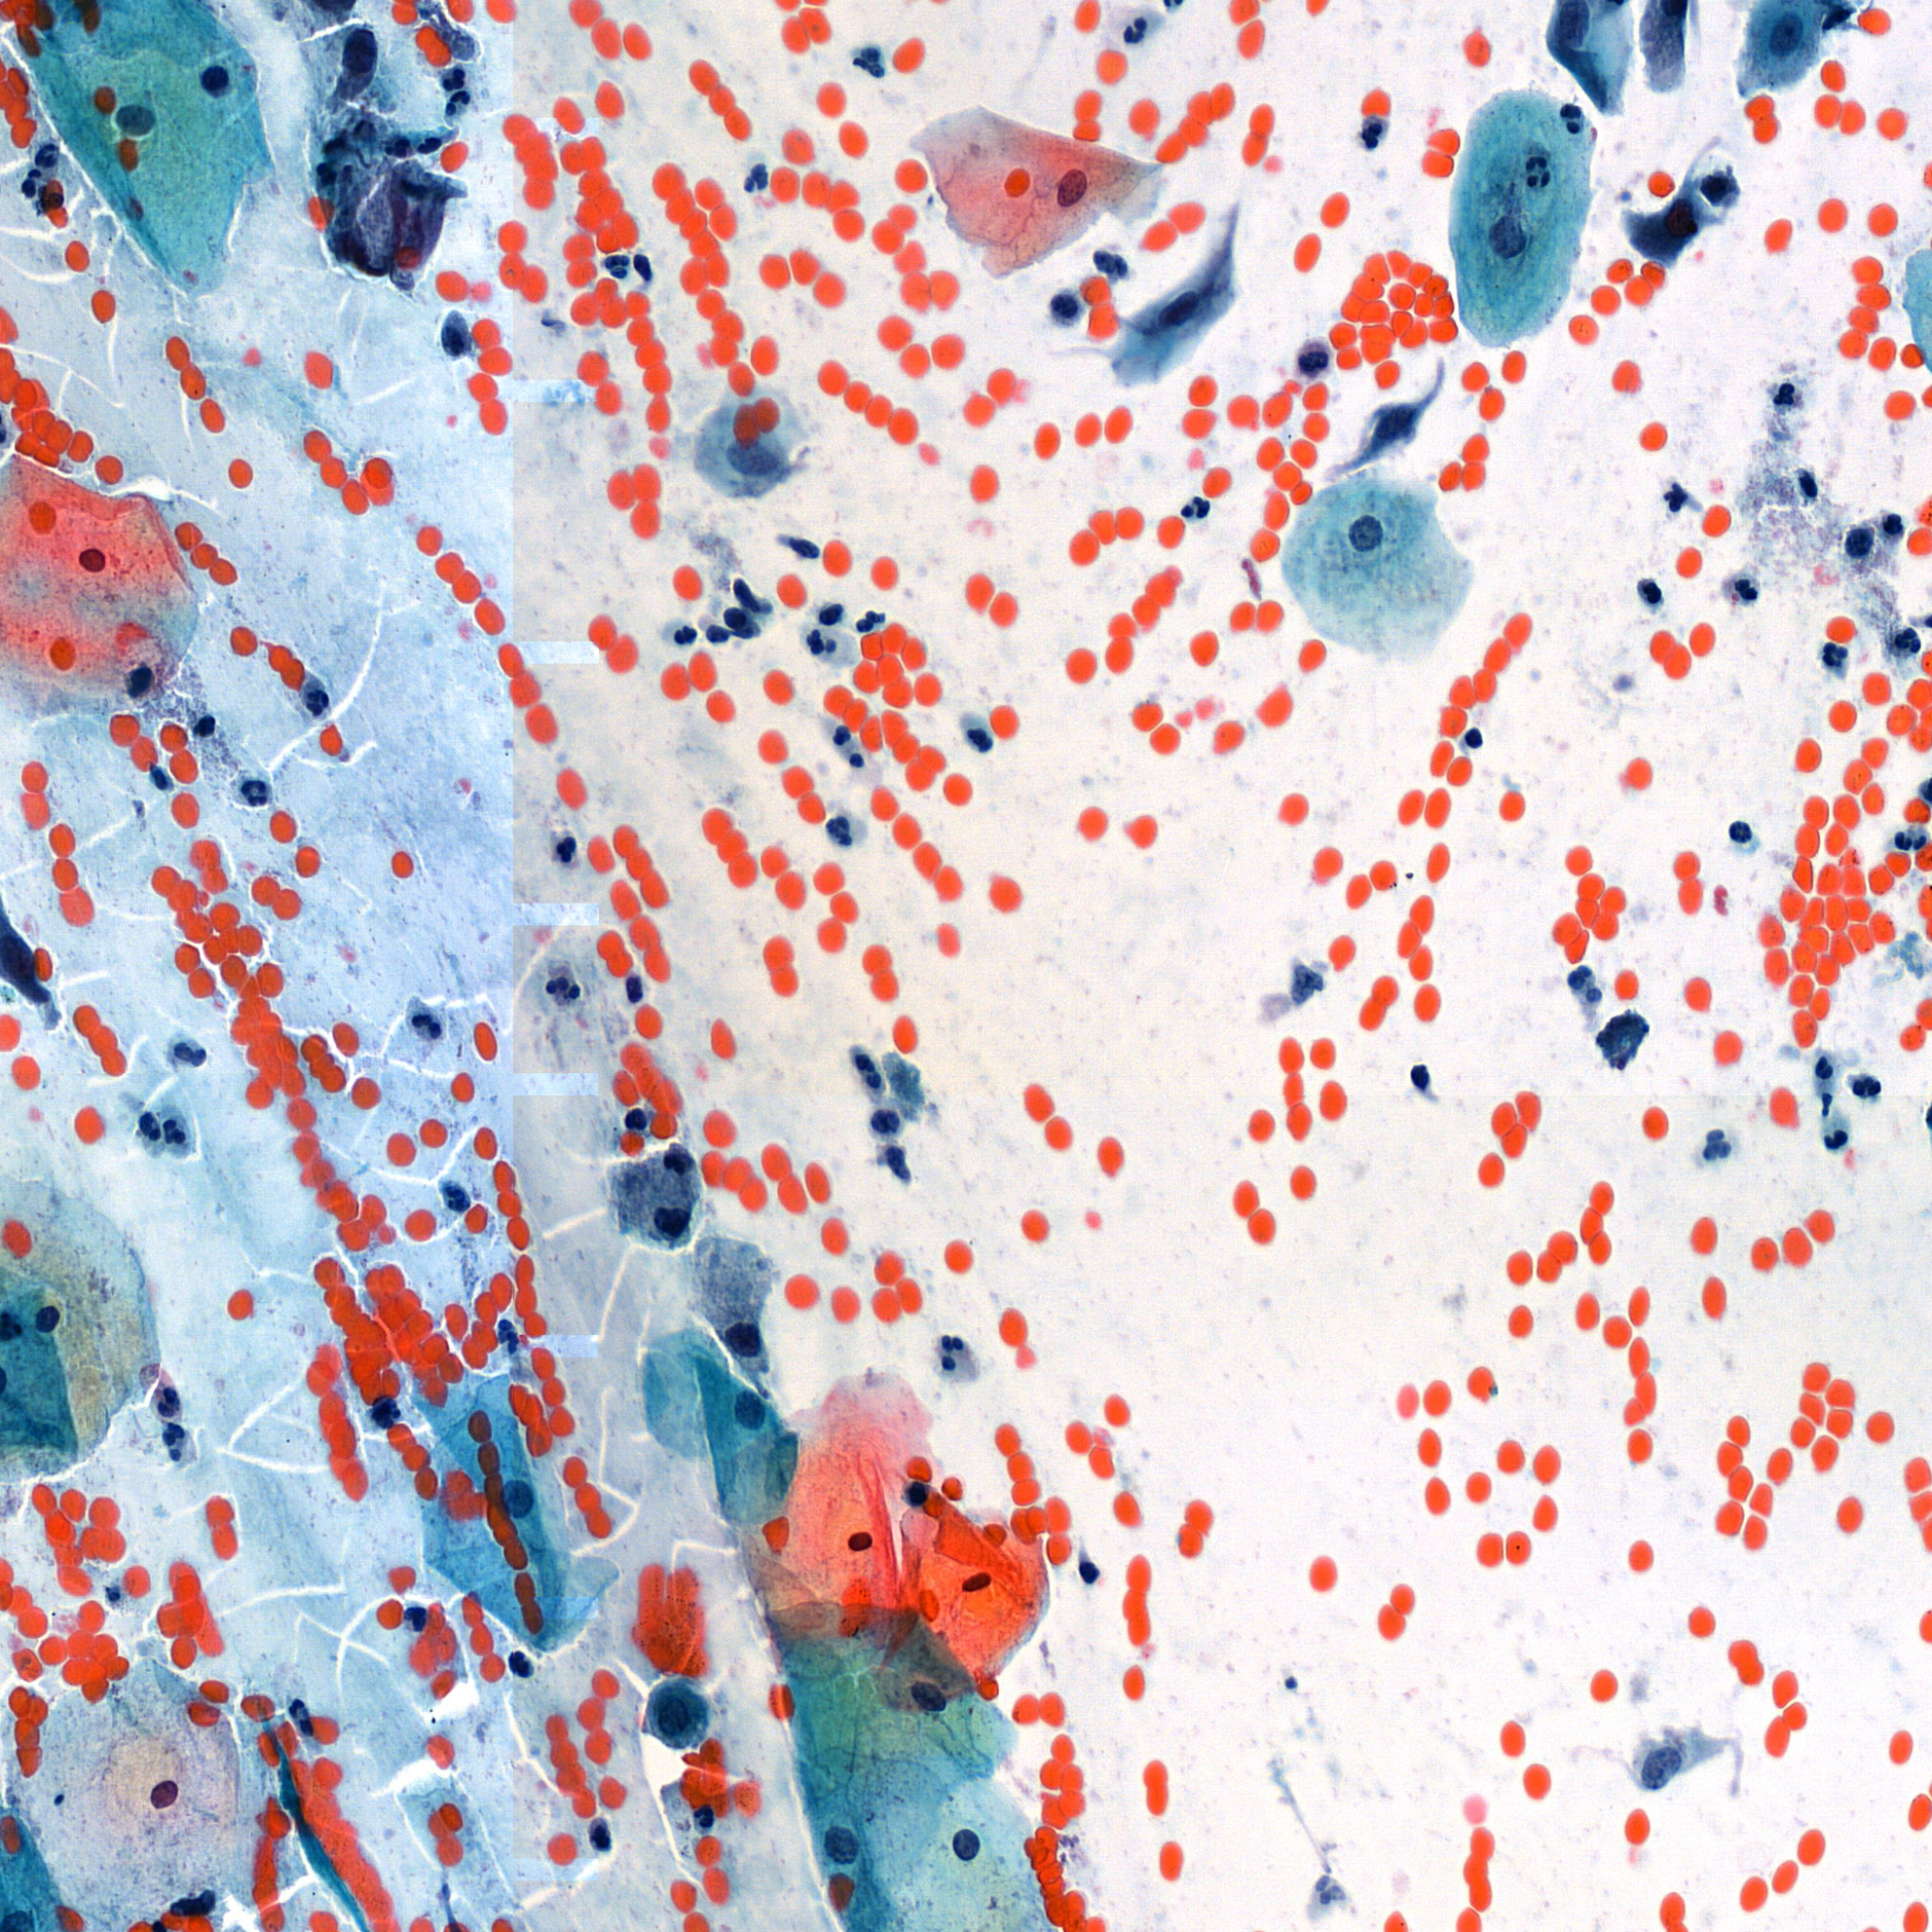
Cervical cytology (conventional smear), Papanicolaou stain.
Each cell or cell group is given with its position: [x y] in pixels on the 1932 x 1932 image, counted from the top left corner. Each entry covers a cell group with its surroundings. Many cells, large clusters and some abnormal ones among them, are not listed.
Normal cells (NILM) at [1810 42]
Normal cells (NILM) at [185 190]
Normal cells (NILM) at [1050 202]
Normal cells (NILM) at [1374 564]
Normal cells (NILM) at [33 1356]
Normal cells (NILM) at [1049 1887]